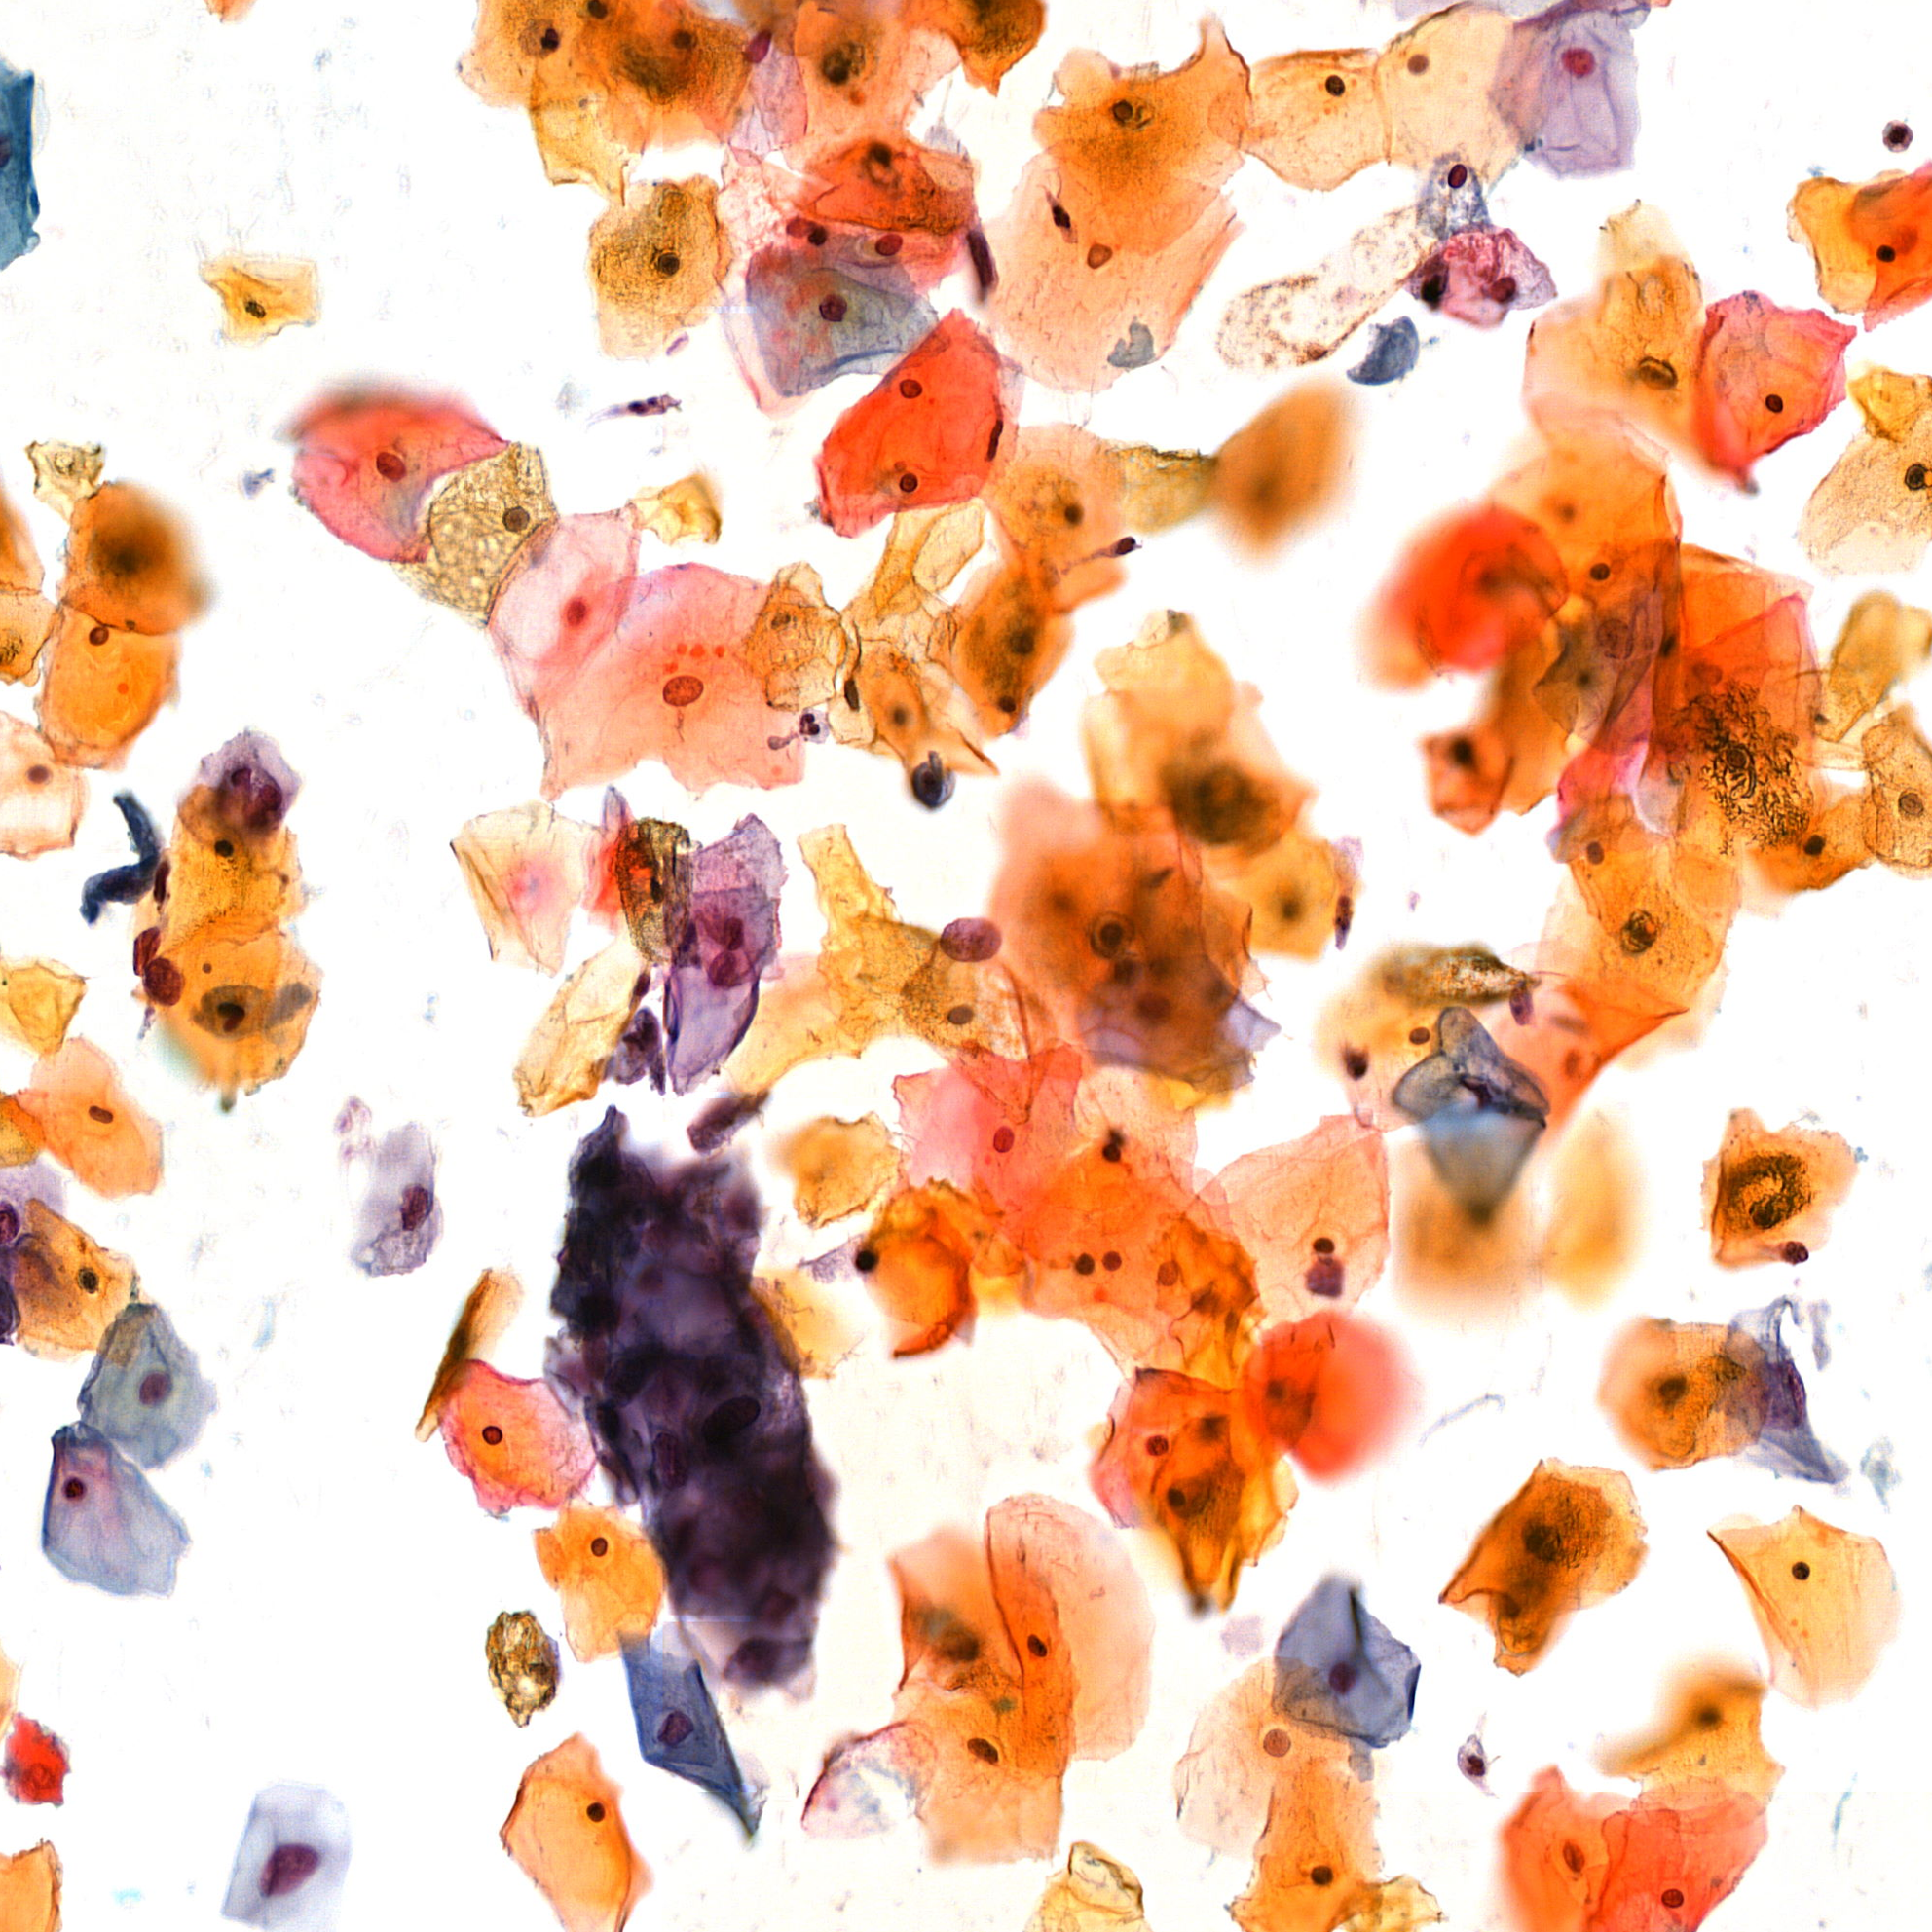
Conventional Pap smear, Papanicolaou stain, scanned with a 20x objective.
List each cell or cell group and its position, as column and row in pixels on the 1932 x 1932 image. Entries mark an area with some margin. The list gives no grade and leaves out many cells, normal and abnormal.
Epithelial cell abnormality: column 289, row 1868
Normal cells (NILM): column 1569, row 102; column 838, row 314; column 1230, row 1049; column 1473, row 1110; column 27, row 1243; column 1773, row 1405; column 137, row 1449; column 1345, row 1666; column 717, row 1757